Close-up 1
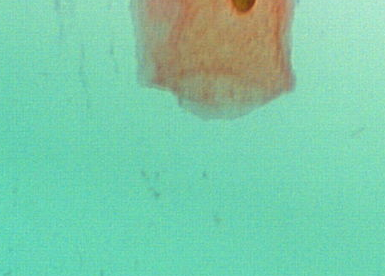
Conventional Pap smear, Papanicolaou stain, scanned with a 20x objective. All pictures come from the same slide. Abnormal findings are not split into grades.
Screening result: unsuitable for assessment
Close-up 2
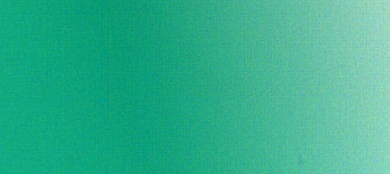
Screening result: unsuitable for assessment
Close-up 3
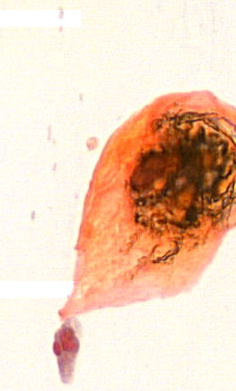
Screening result: unsuitable for assessment